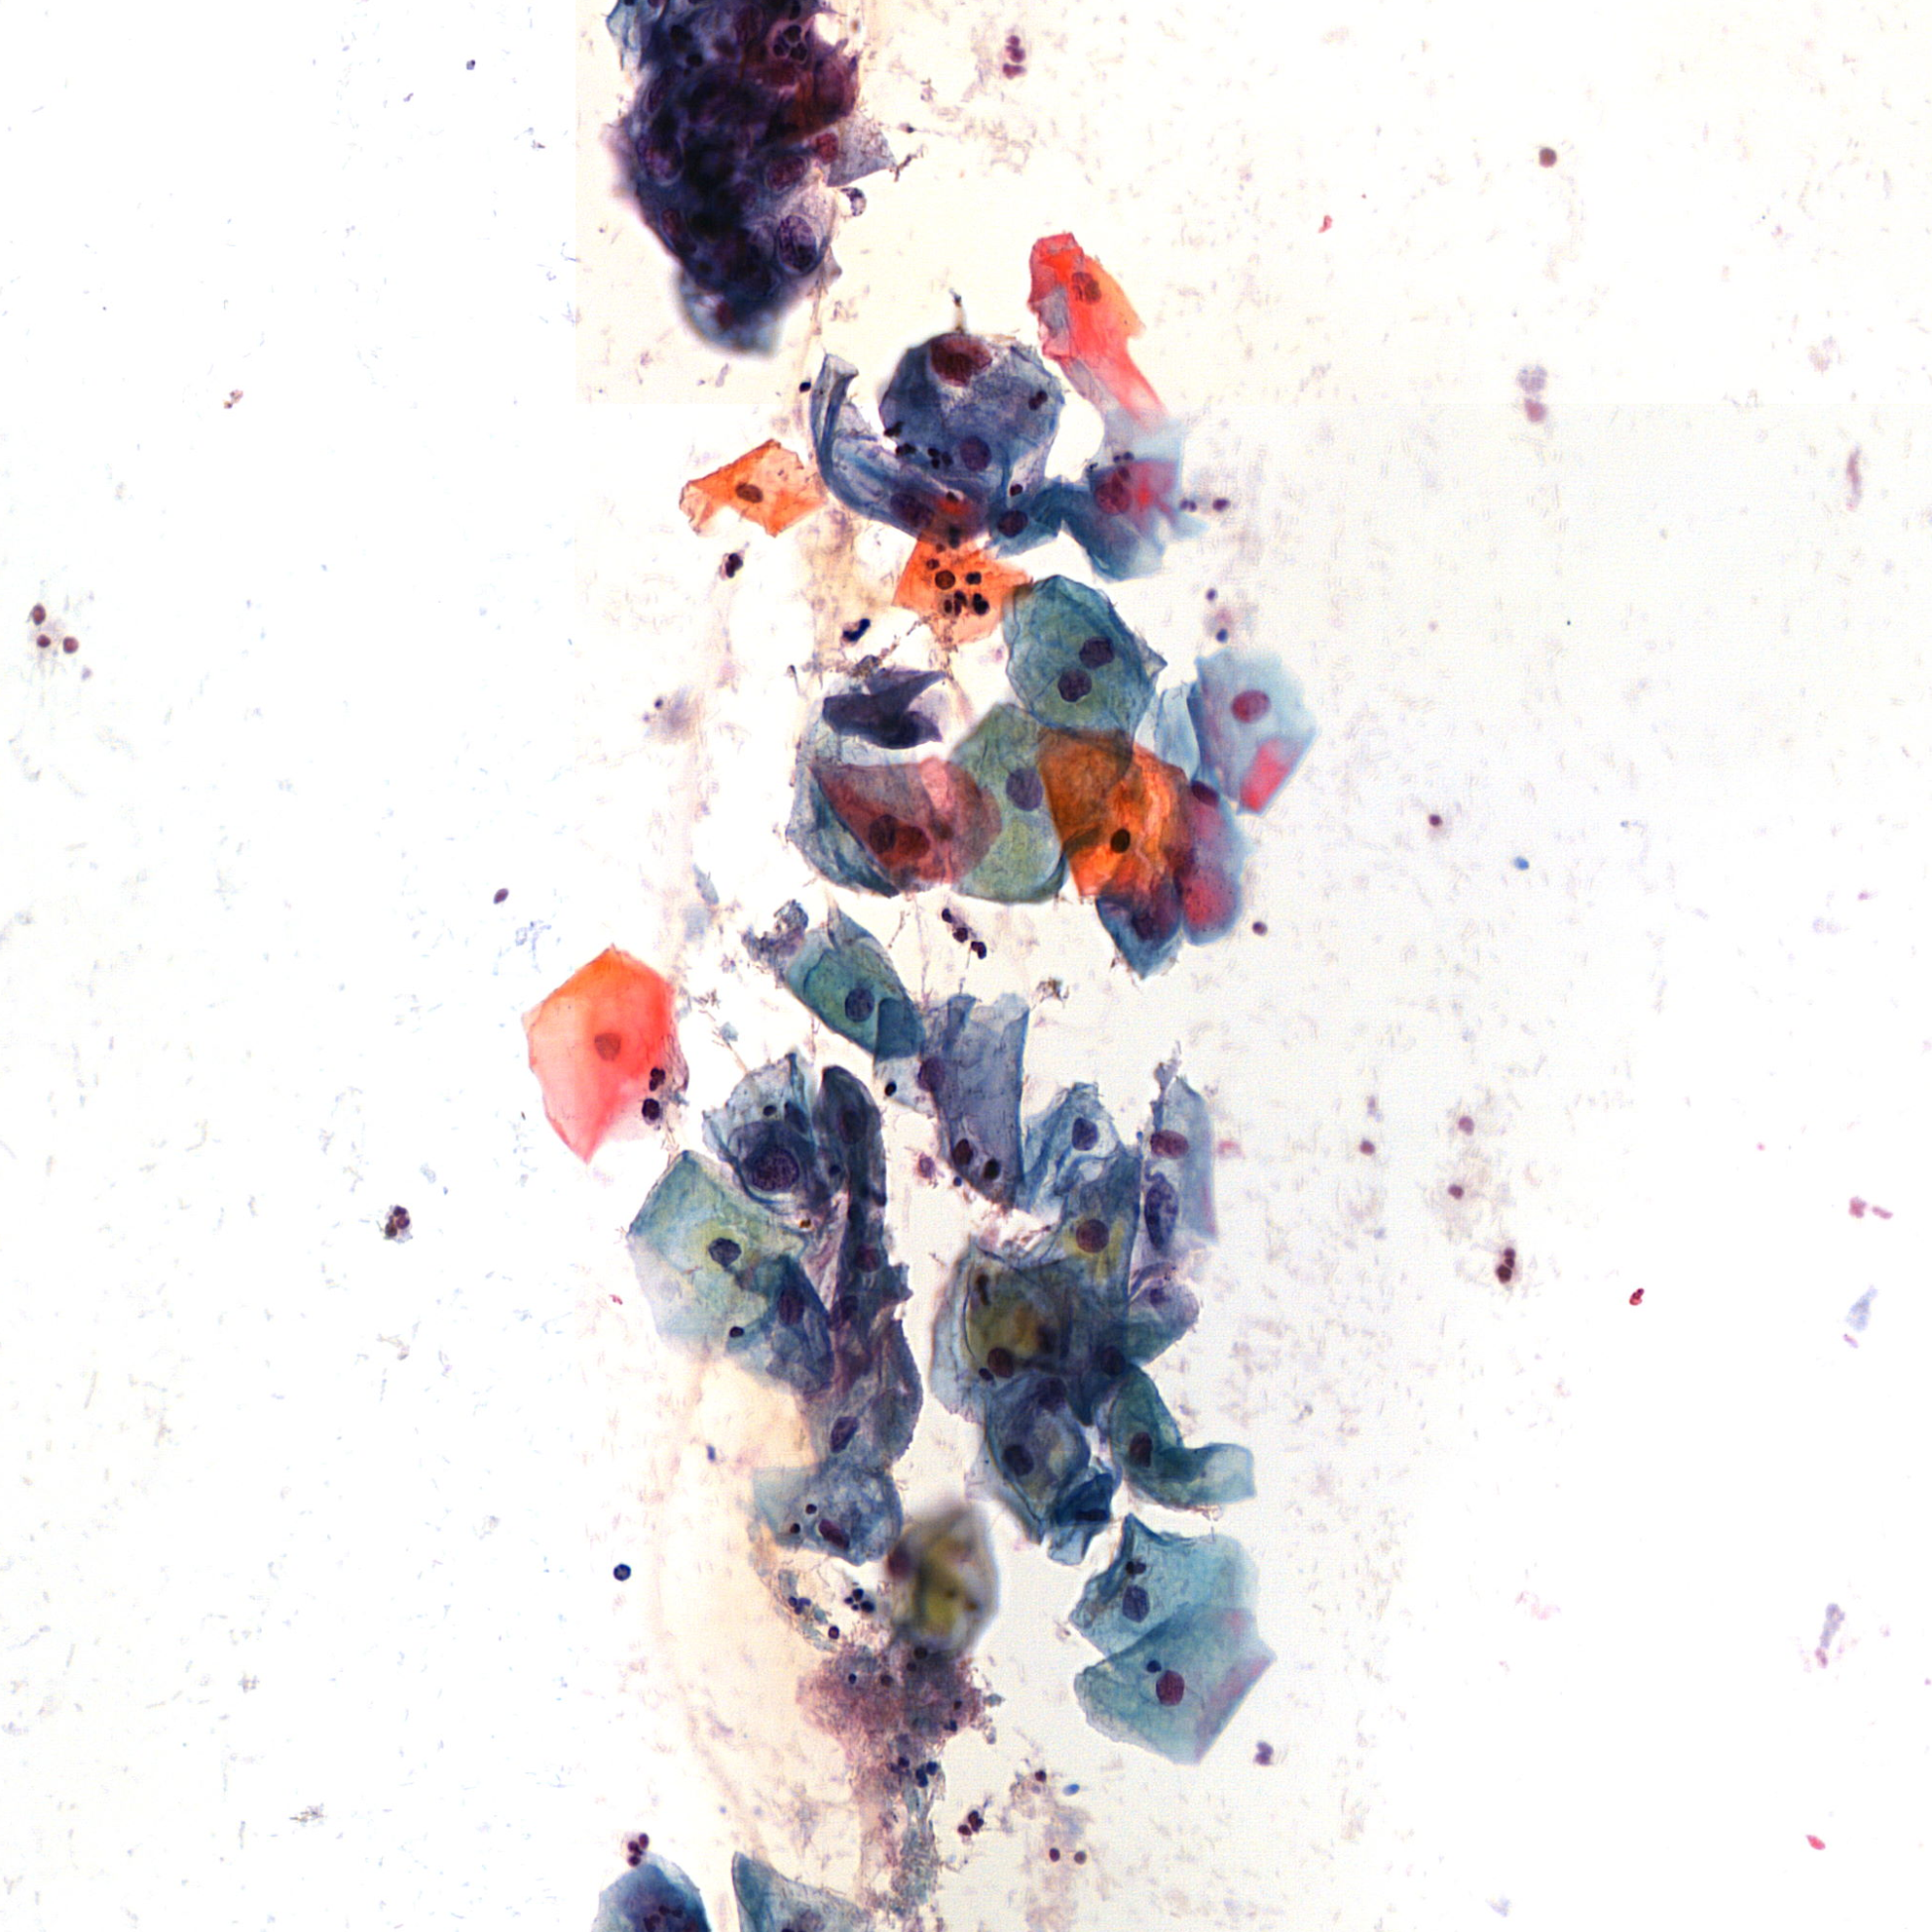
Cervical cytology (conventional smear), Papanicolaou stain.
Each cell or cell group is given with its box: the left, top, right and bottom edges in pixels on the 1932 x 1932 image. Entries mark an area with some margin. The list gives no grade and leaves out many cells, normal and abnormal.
1. Abnormal epithelial cells: left=584, top=94, right=925, bottom=441